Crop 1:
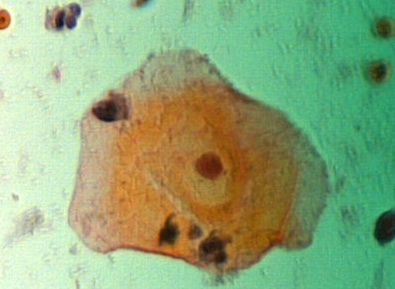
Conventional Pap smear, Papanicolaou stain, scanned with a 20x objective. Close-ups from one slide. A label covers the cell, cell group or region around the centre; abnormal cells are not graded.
Interpretation: normal, NILM.
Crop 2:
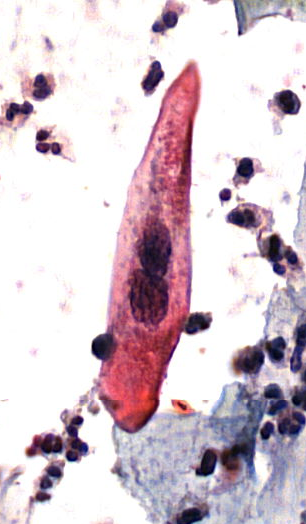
Interpretation: abnormal cells (epithelial cell abnormality).
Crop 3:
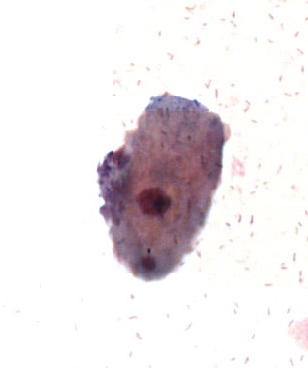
Seen here: normal, NILM.
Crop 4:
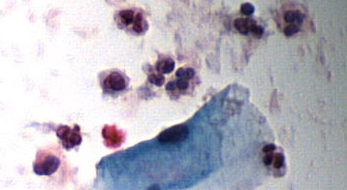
Interpretation: normal, NILM.
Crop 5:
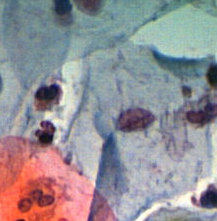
Read as normal, NILM.
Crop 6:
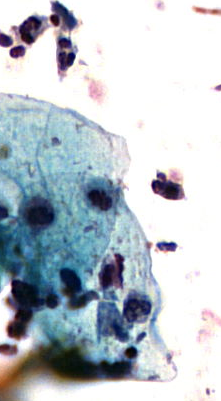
Read as normal, NILM.